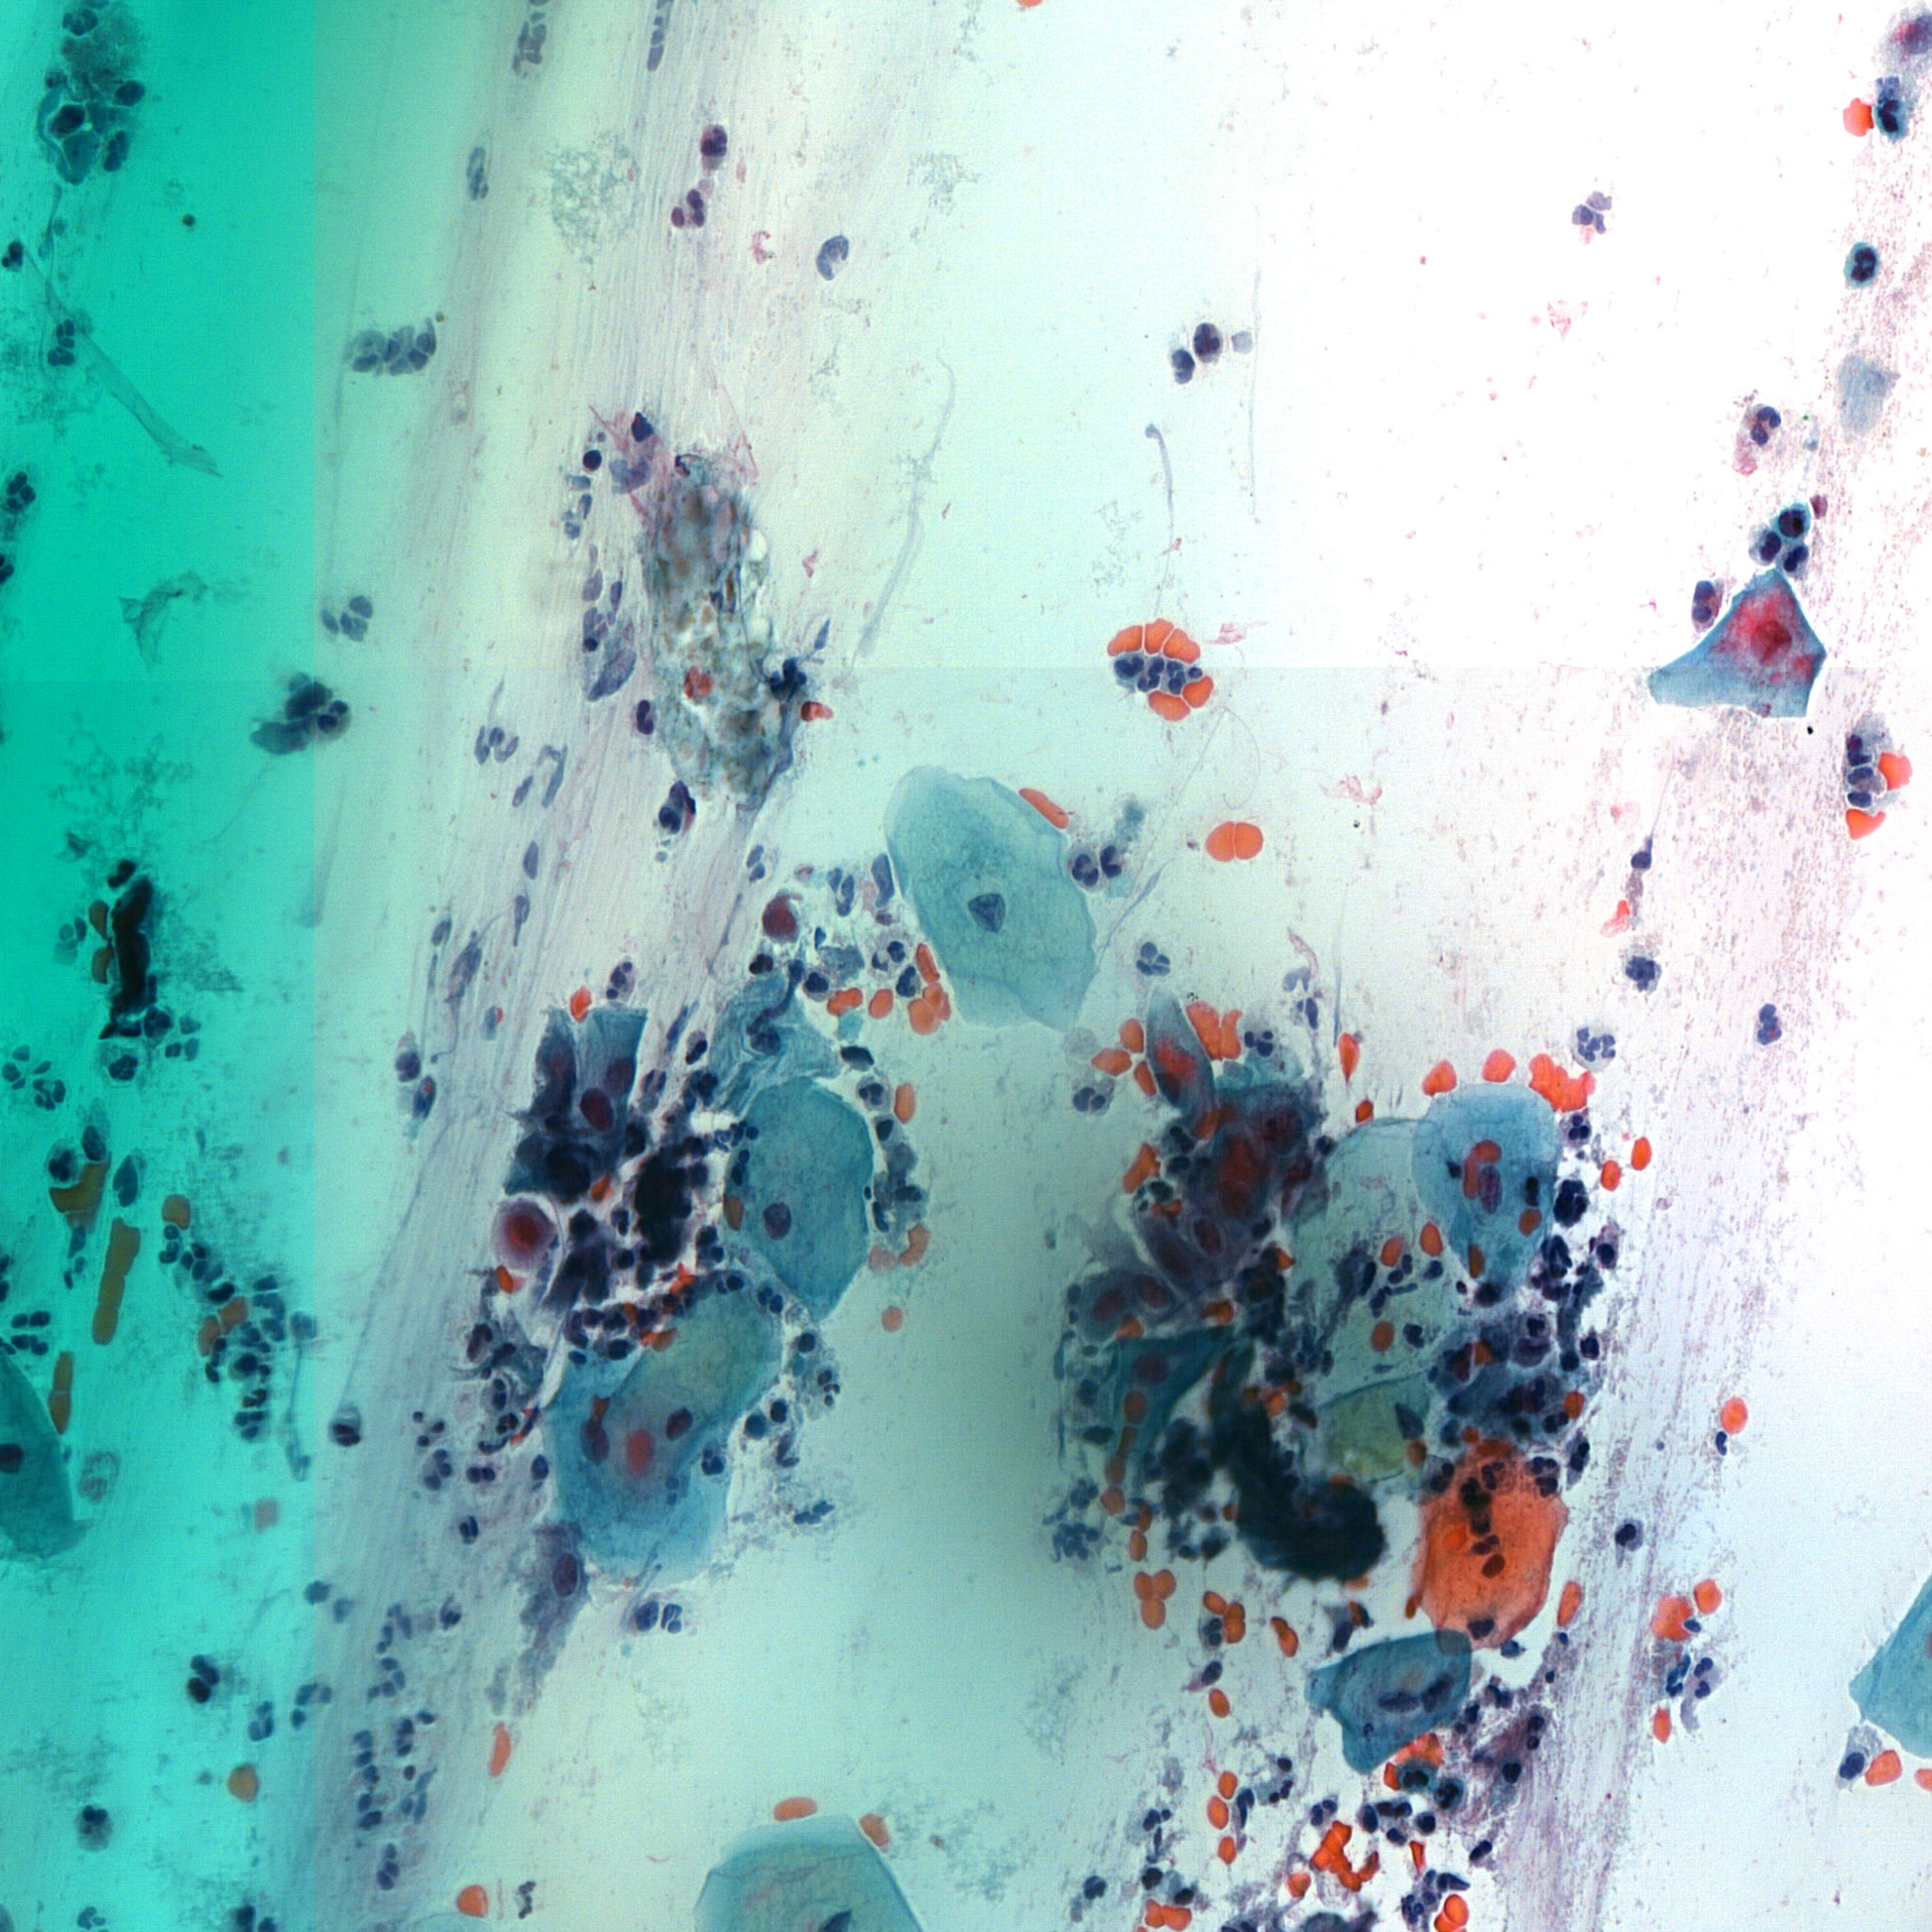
Cervical cytology (conventional smear), Papanicolaou stain.
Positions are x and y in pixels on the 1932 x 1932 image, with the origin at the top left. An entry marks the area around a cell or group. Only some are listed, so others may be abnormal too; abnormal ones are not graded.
Abnormal epithelial cells: x=578, y=1103
No epithelial abnormality (NILM): x=994, y=899; x=1489, y=1523; x=1389, y=1707